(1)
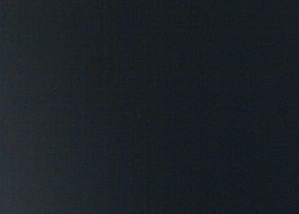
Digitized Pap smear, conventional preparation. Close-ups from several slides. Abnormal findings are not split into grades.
Classified as not interpretable.
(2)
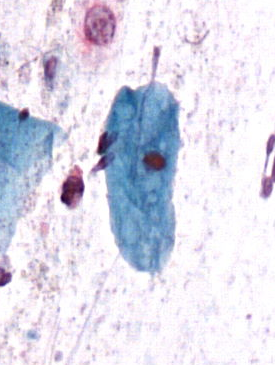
Classified as no epithelial abnormality (NILM).
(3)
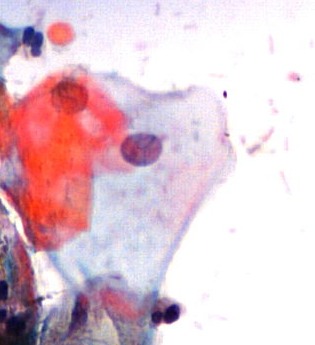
No epithelial abnormality (NILM).
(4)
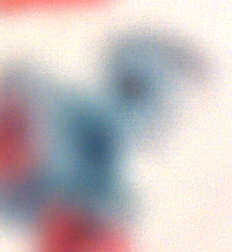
Interpretation: not interpretable.
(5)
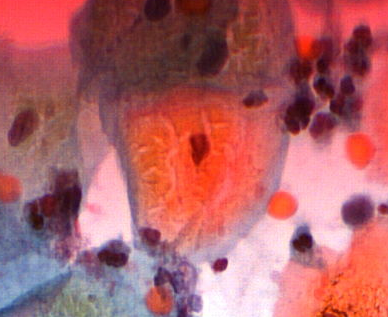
Seen here: no epithelial abnormality (NILM).
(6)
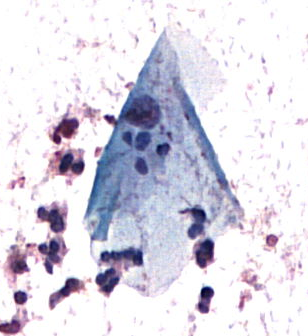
Interpretation: no epithelial abnormality (NILM).
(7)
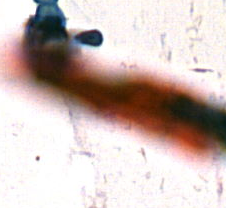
Classified as not interpretable.
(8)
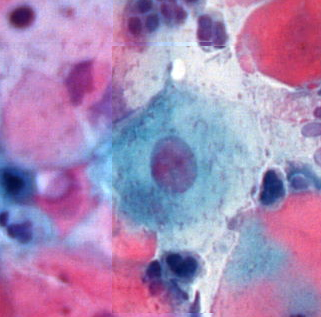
Abnormal cells (epithelial cell abnormality).